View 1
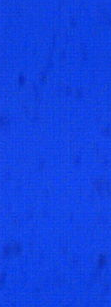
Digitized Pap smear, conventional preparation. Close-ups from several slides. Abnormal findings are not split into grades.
Screening result: unsuitable for assessment
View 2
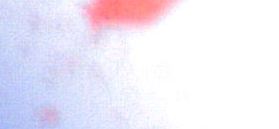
Screening result: unsuitable for assessment
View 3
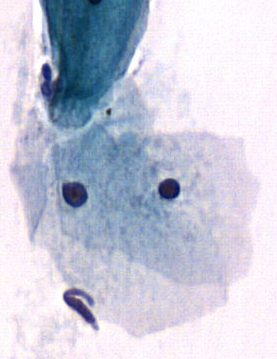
Screening result: normal cells (NILM)
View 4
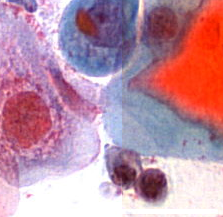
Screening result: abnormal cells (epithelial cell abnormality)
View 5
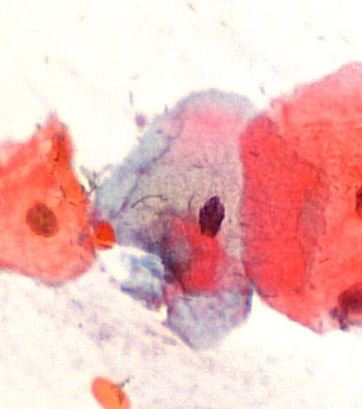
Screening result: normal cells (NILM)
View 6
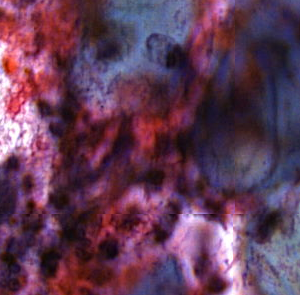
Screening result: unsuitable for assessment
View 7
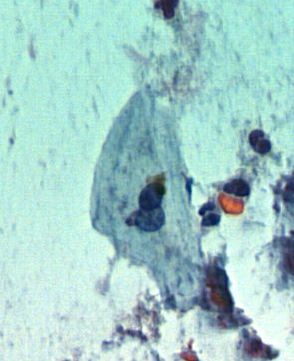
Screening result: abnormal cells (epithelial cell abnormality)
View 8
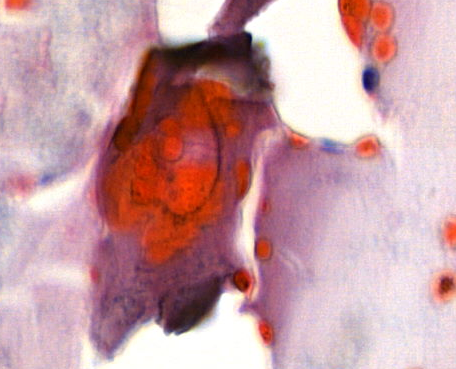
Screening result: unsuitable for assessment